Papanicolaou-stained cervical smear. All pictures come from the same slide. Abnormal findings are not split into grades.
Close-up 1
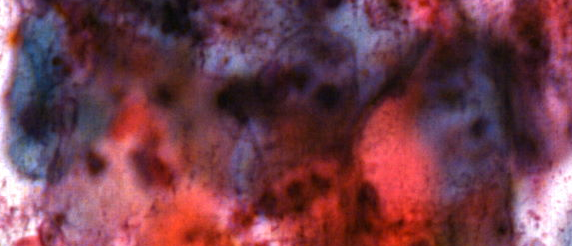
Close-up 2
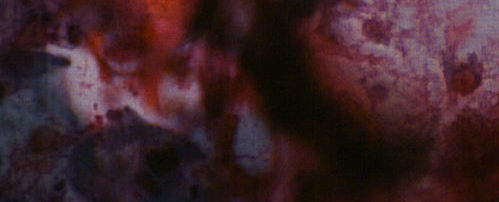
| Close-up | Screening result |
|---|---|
| 1 | not interpretable |
| 2 | not interpretable |